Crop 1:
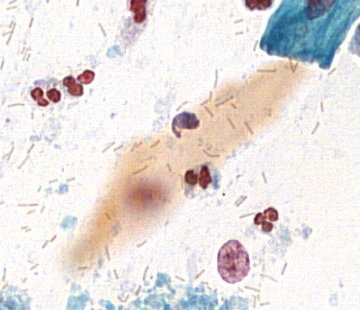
Papanicolaou-stained cervical smear.
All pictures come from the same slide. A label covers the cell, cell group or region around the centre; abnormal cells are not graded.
Screening result: unsuitable for assessment
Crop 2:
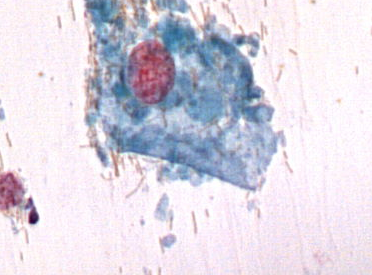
Screening result: normal, NILM
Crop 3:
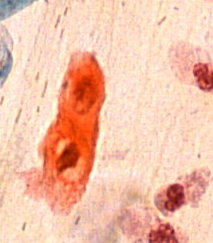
Screening result: abnormal cells (epithelial cell abnormality)